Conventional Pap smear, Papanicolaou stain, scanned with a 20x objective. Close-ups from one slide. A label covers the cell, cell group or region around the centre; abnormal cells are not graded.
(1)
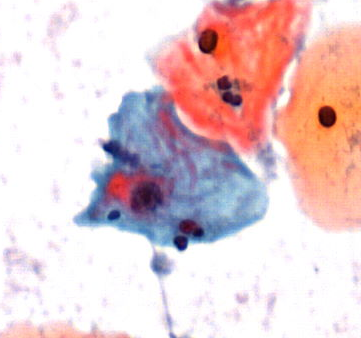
Screening result: normal, NILM
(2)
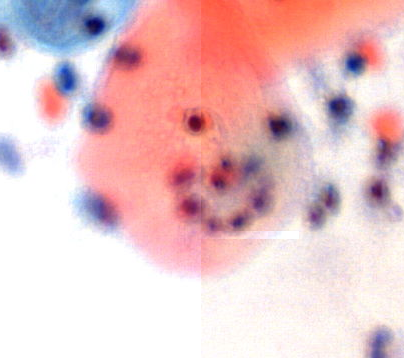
Screening result: unsuitable for assessment